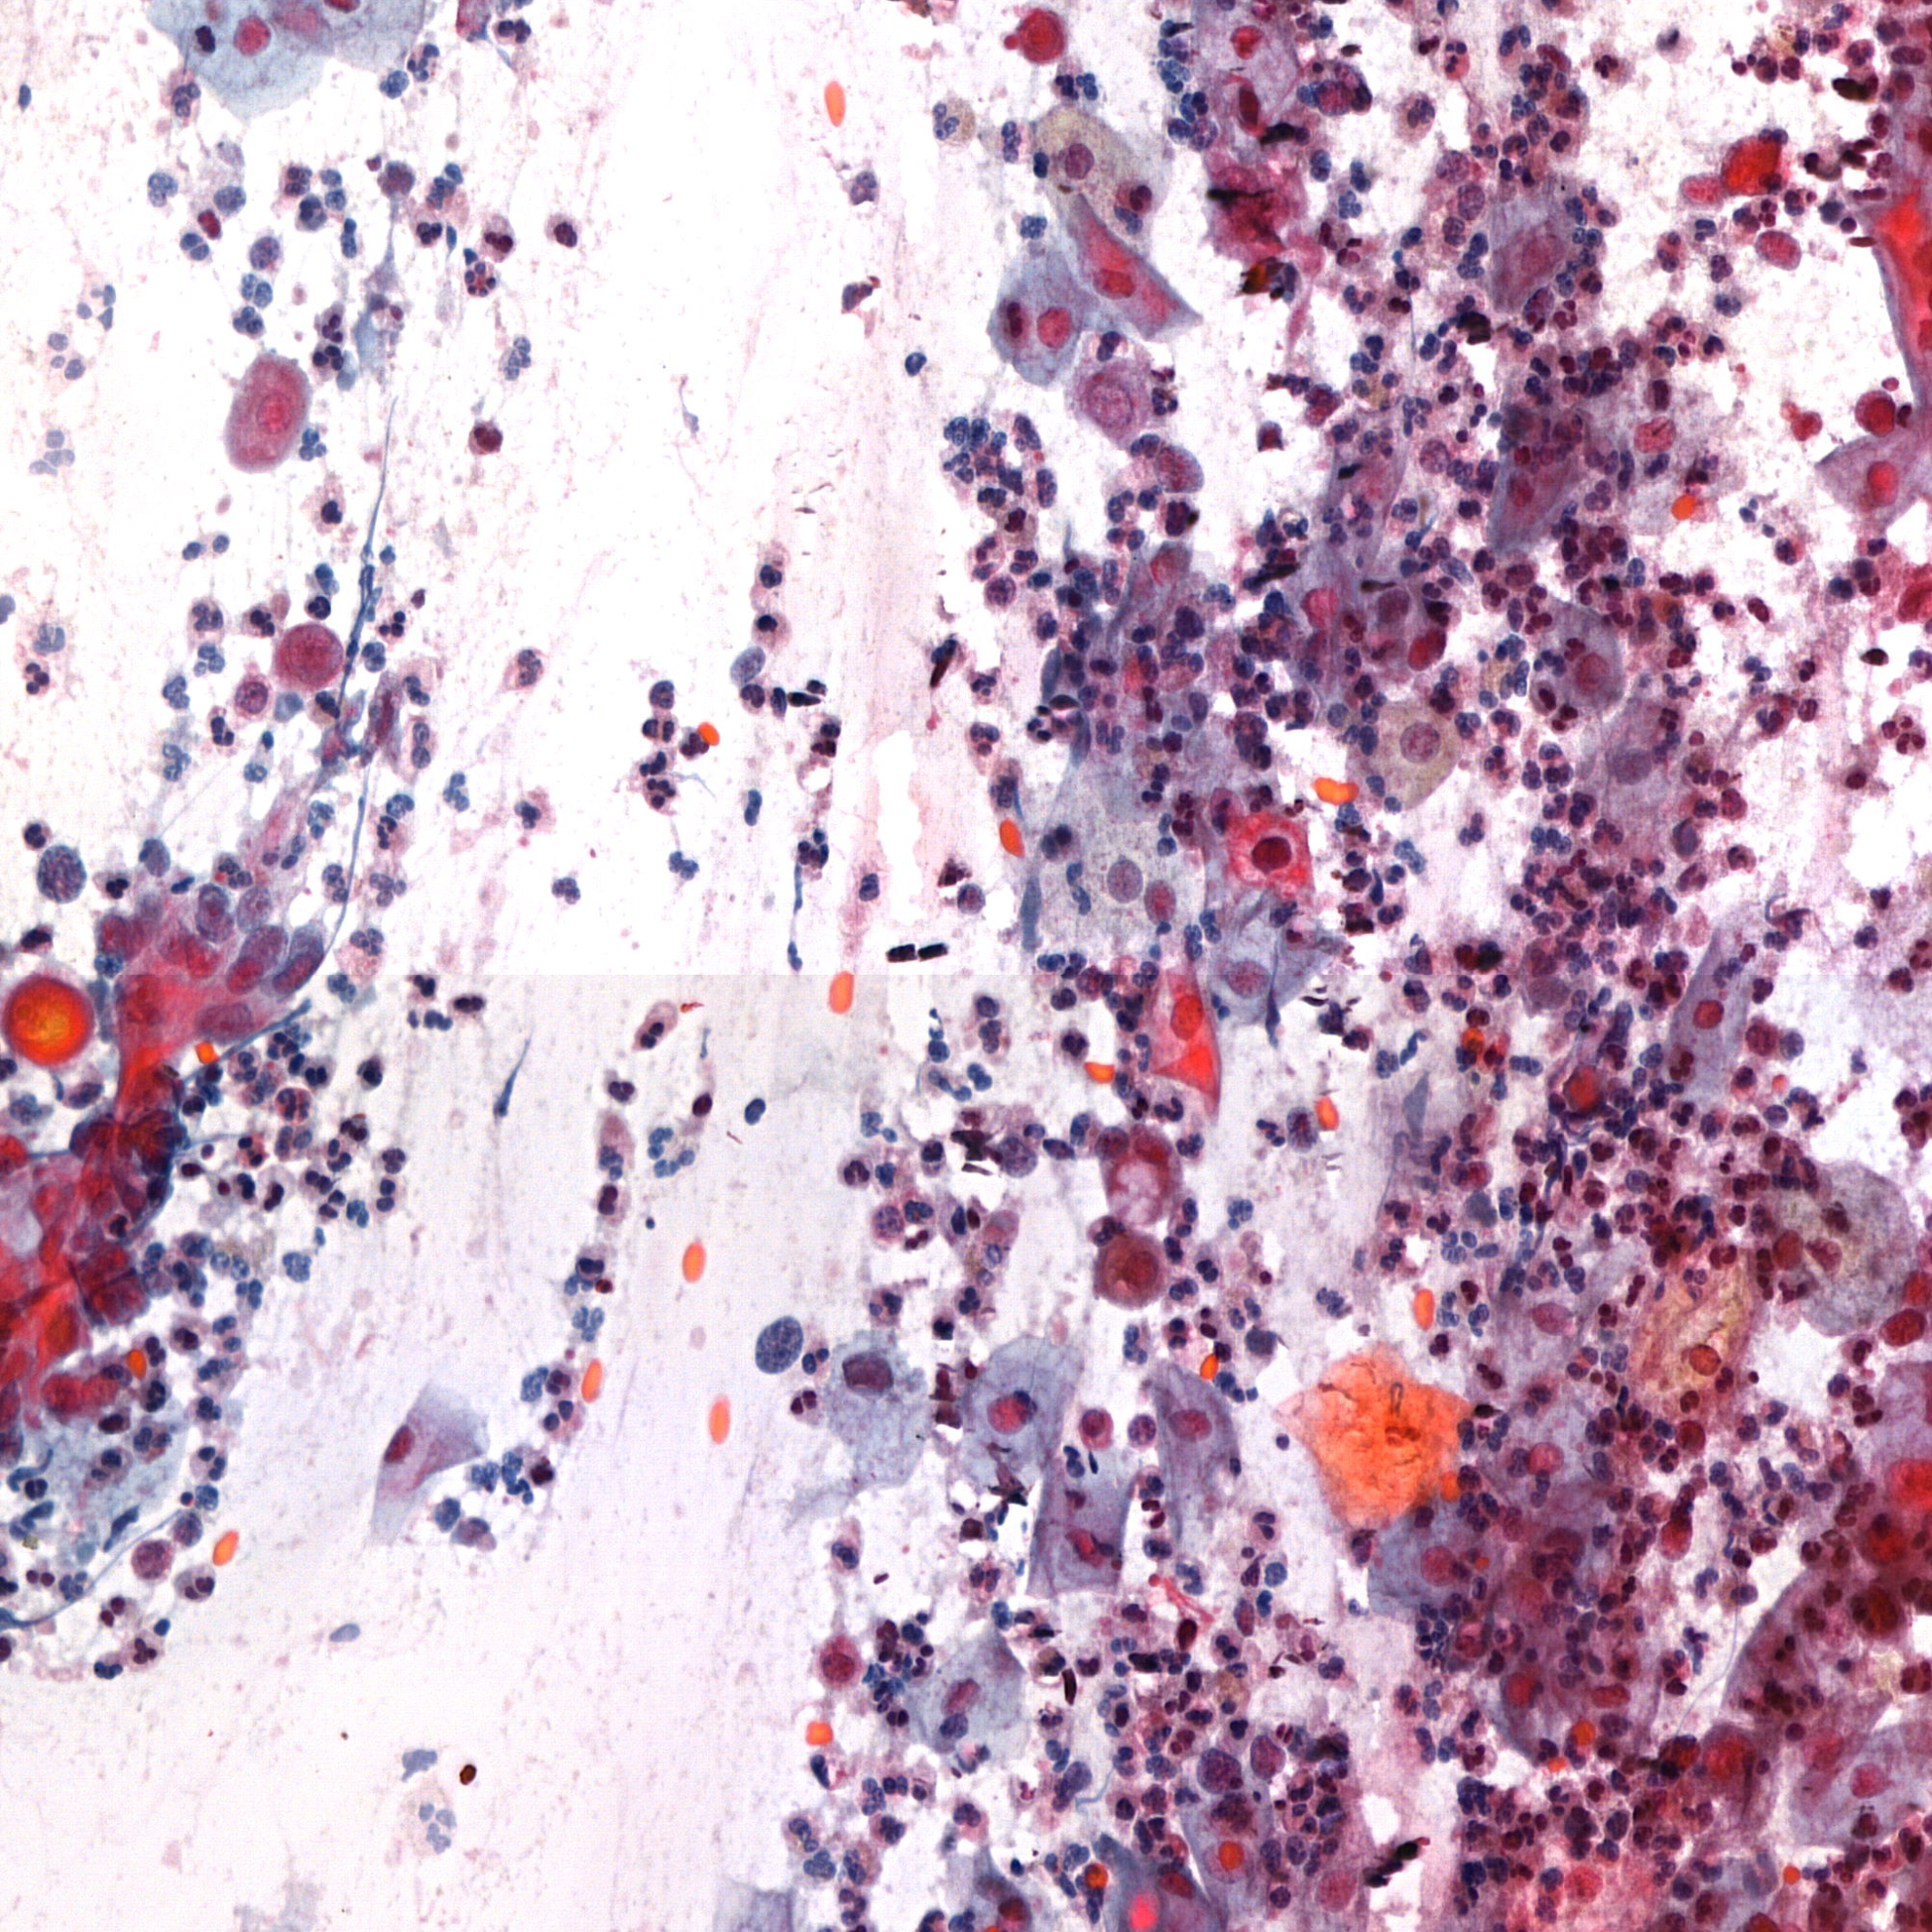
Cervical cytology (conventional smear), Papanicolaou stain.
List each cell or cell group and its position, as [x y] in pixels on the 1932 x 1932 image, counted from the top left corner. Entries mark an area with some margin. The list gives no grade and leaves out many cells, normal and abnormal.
Not interpretable at [1436 13]
Normal, NILM at [310 22]
Normal, NILM at [219 27]
Normal, NILM at [1103 168]
Not interpretable at [1897 267]
Normal, NILM at [269 407]
Abnormal epithelial cells at [198 996]
Normal, NILM at [1184 1034]
Normal, NILM at [1144 1185]
Abnormal epithelial cells at [45 1346]
Abnormal epithelial cells at [878 1409]
Normal, NILM at [1386 1439]